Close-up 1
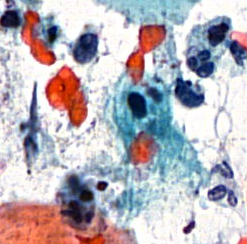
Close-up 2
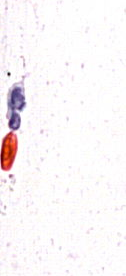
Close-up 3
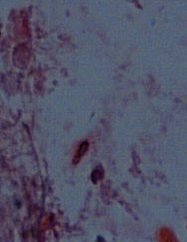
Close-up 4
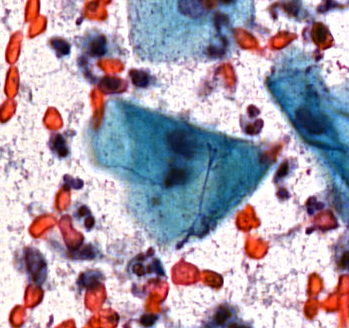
Papanicolaou-stained cervical smear.
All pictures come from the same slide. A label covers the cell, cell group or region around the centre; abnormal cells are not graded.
{"close-up_1": "not interpretable", "close-up_2": "not interpretable", "close-up_3": "not interpretable", "close-up_4": "normal cells (NILM)"}